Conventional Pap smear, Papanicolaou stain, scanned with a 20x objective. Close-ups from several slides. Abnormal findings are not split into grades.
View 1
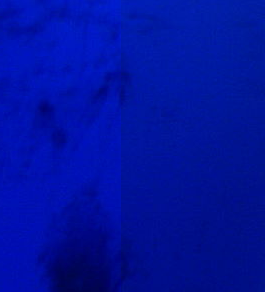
Interpretation: not interpretable.
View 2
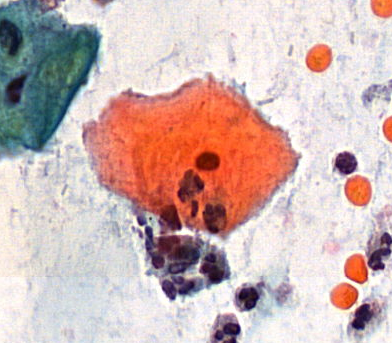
Seen here: no epithelial abnormality (NILM).
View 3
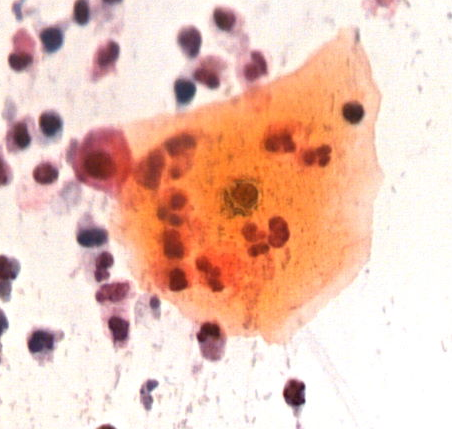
No epithelial abnormality (NILM).
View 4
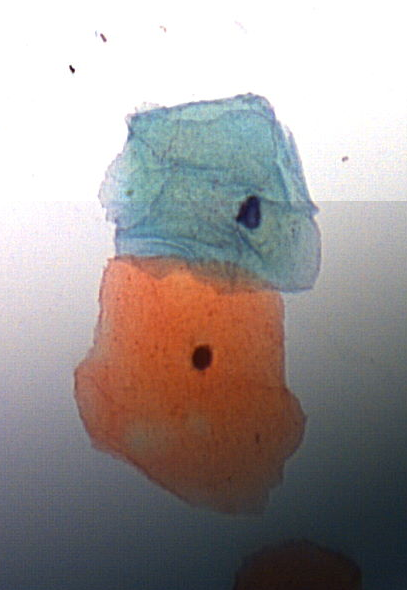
Interpretation: no epithelial abnormality (NILM).
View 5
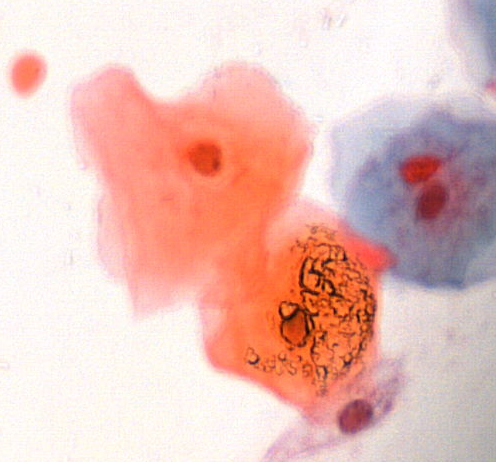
No epithelial abnormality (NILM).
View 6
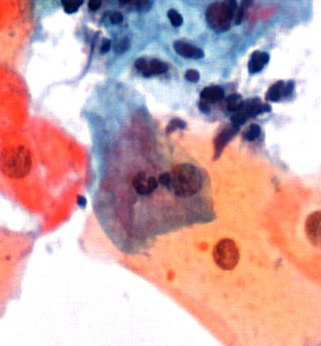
Read as no epithelial abnormality (NILM).
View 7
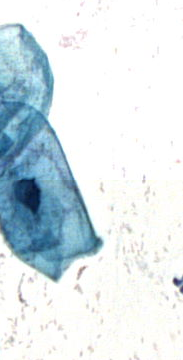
No epithelial abnormality (NILM).
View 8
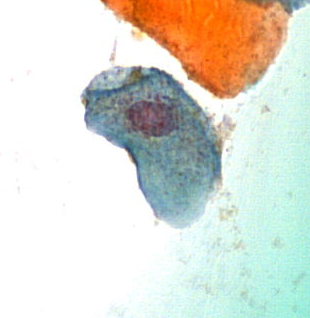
Seen here: abnormal epithelial cells.